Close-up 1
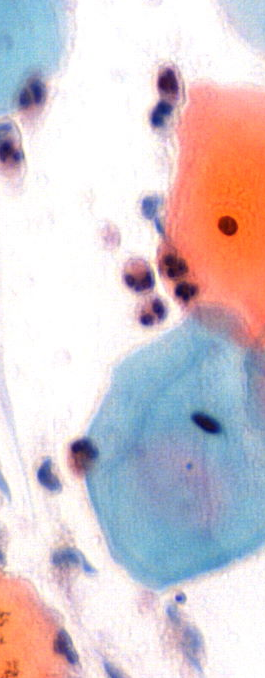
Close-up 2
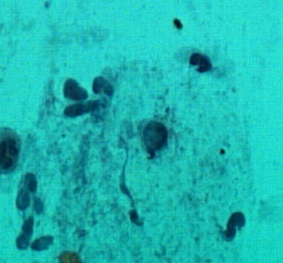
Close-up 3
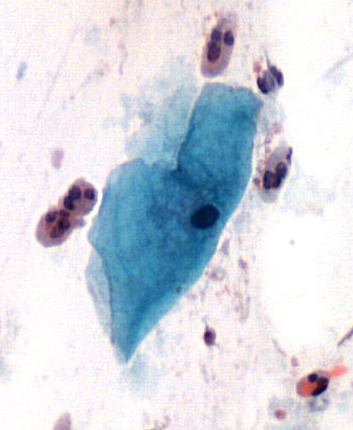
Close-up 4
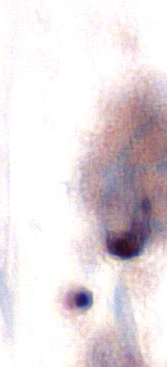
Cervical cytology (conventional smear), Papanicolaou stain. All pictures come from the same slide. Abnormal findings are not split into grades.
Close-up 1: not interpretable
Close-up 2: not interpretable
Close-up 3: no epithelial abnormality (NILM)
Close-up 4: not interpretable